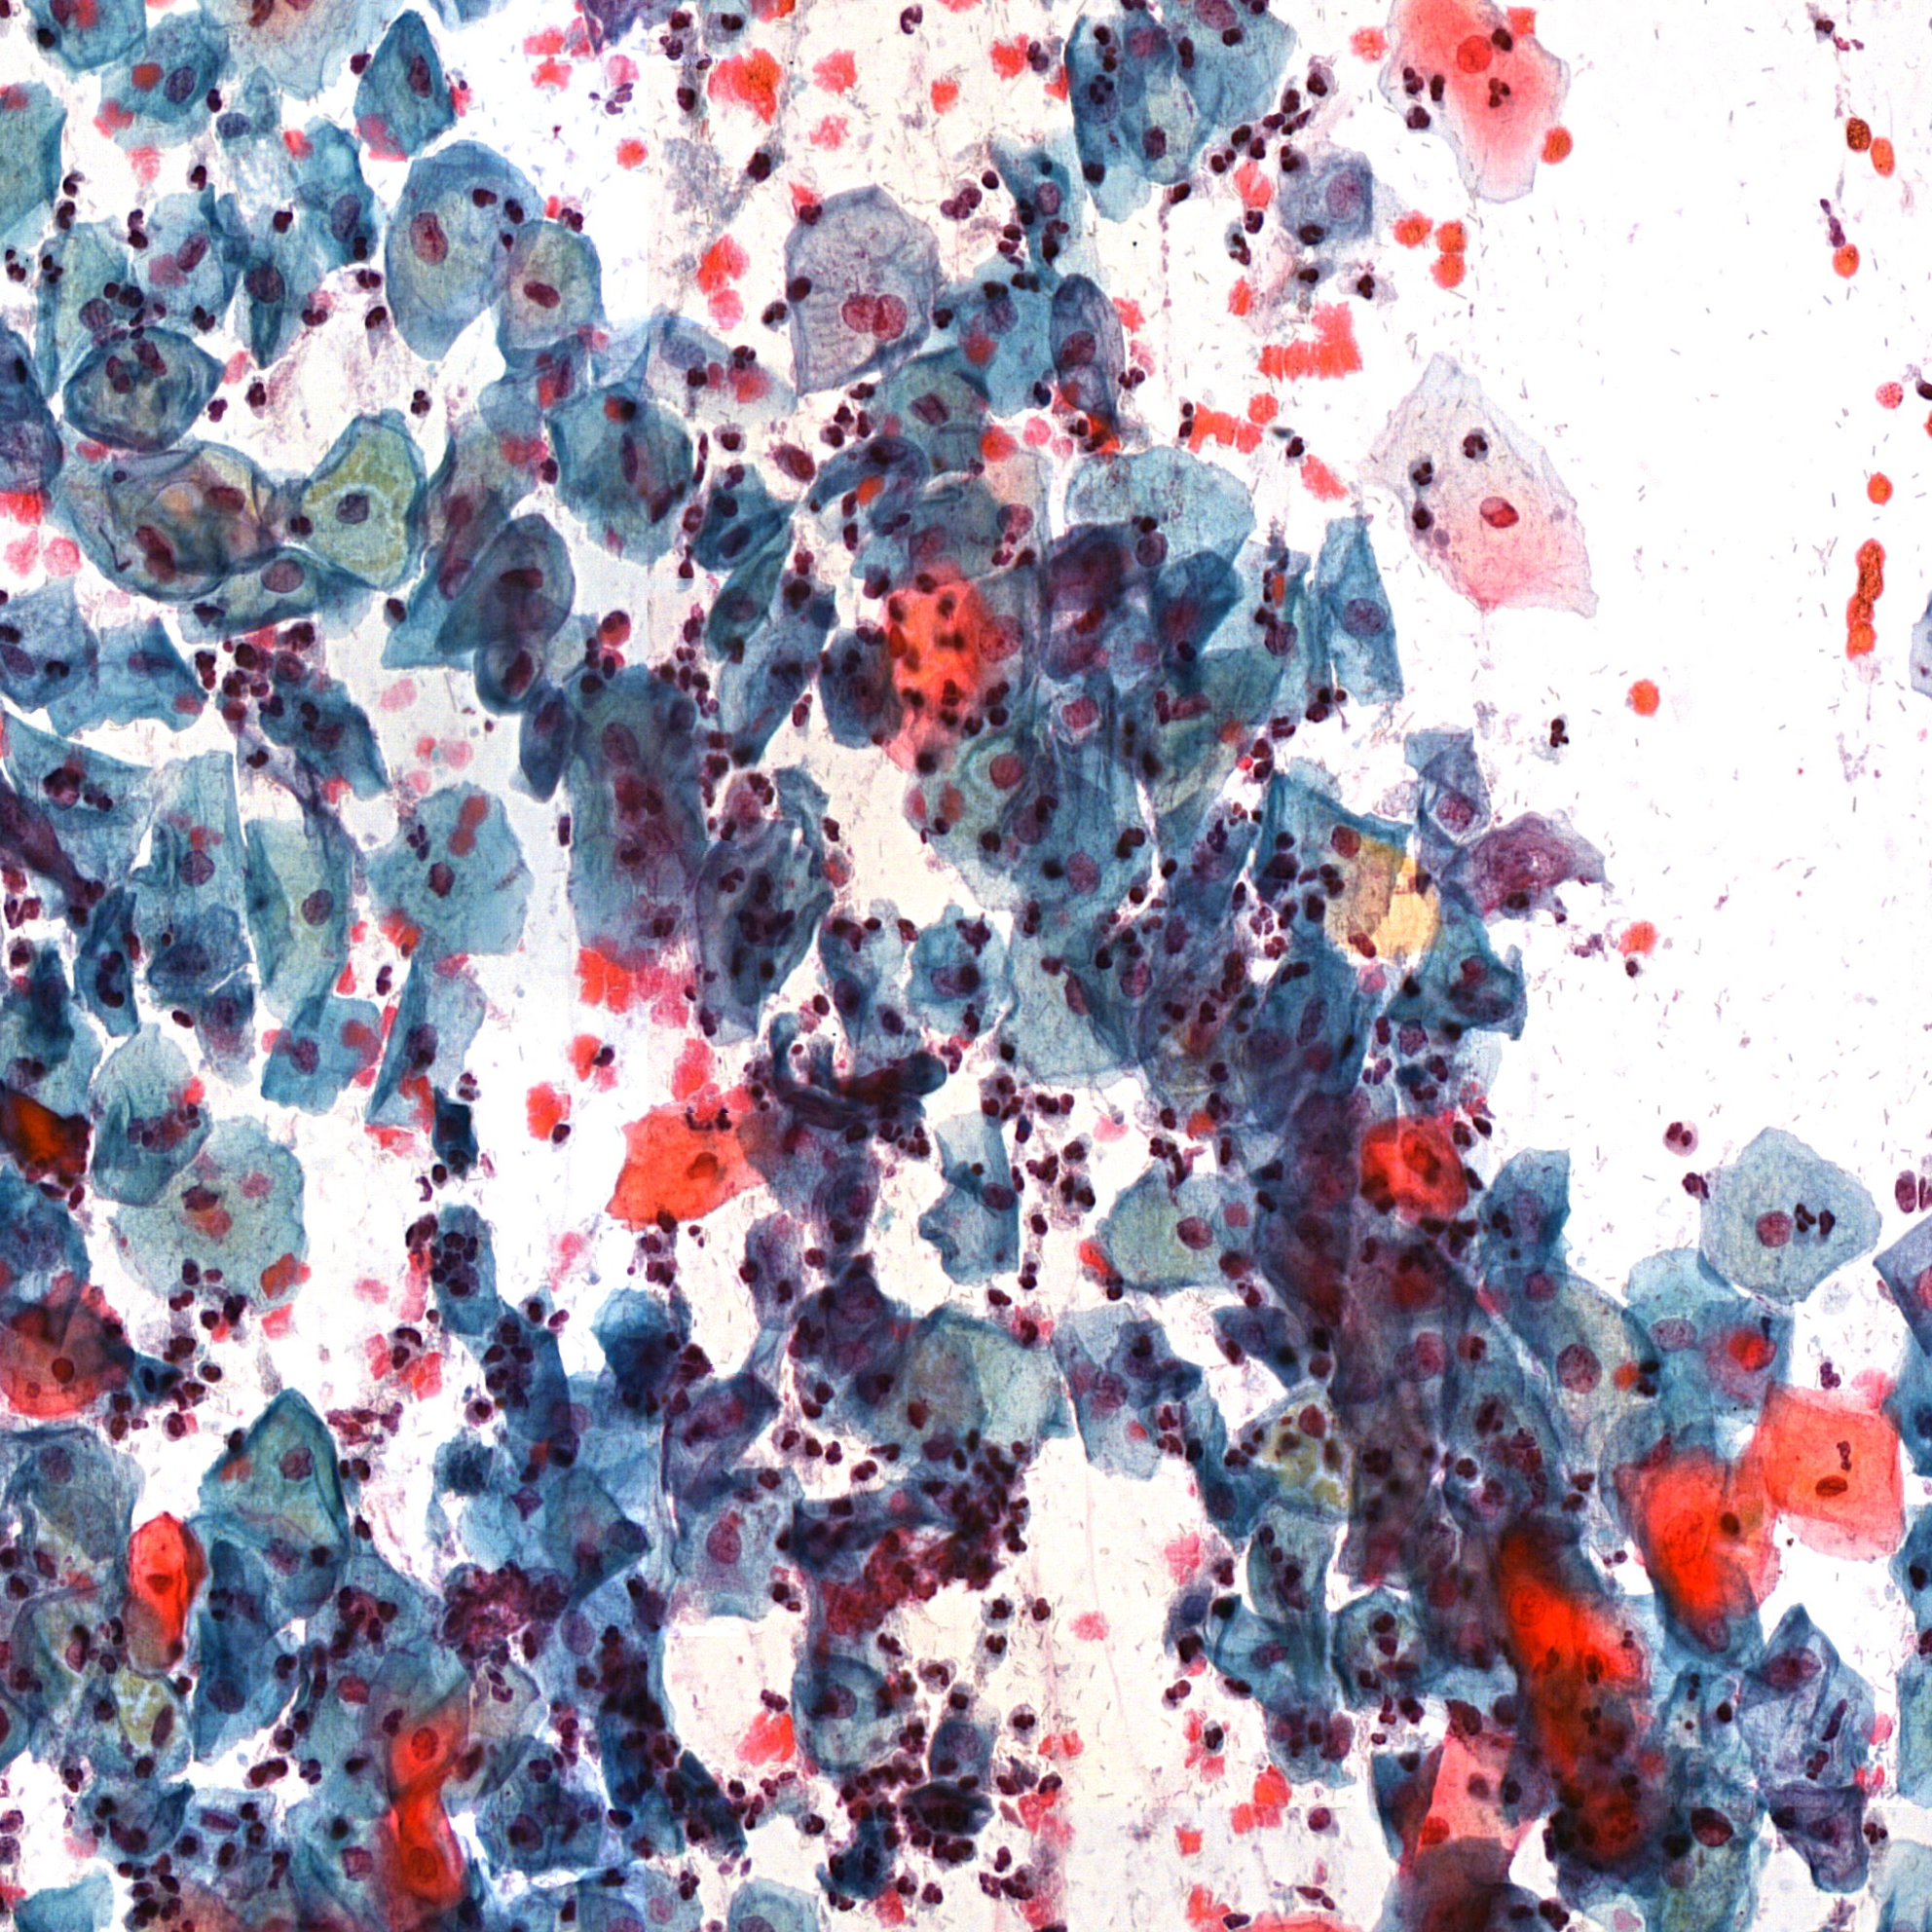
Papanicolaou-stained cervical smear.
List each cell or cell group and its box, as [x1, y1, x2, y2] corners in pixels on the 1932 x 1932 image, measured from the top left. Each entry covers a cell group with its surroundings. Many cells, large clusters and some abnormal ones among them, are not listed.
Negative for intraepithelial lesion or malignancy (NILM) at [180, 581, 463, 880]
Negative for intraepithelial lesion or malignancy (NILM) at [447, 581, 837, 1072]
Epithelial cell abnormality at [1380, 1068, 1656, 1378]
Unsuitable for assessment at [456, 1743, 689, 1932]